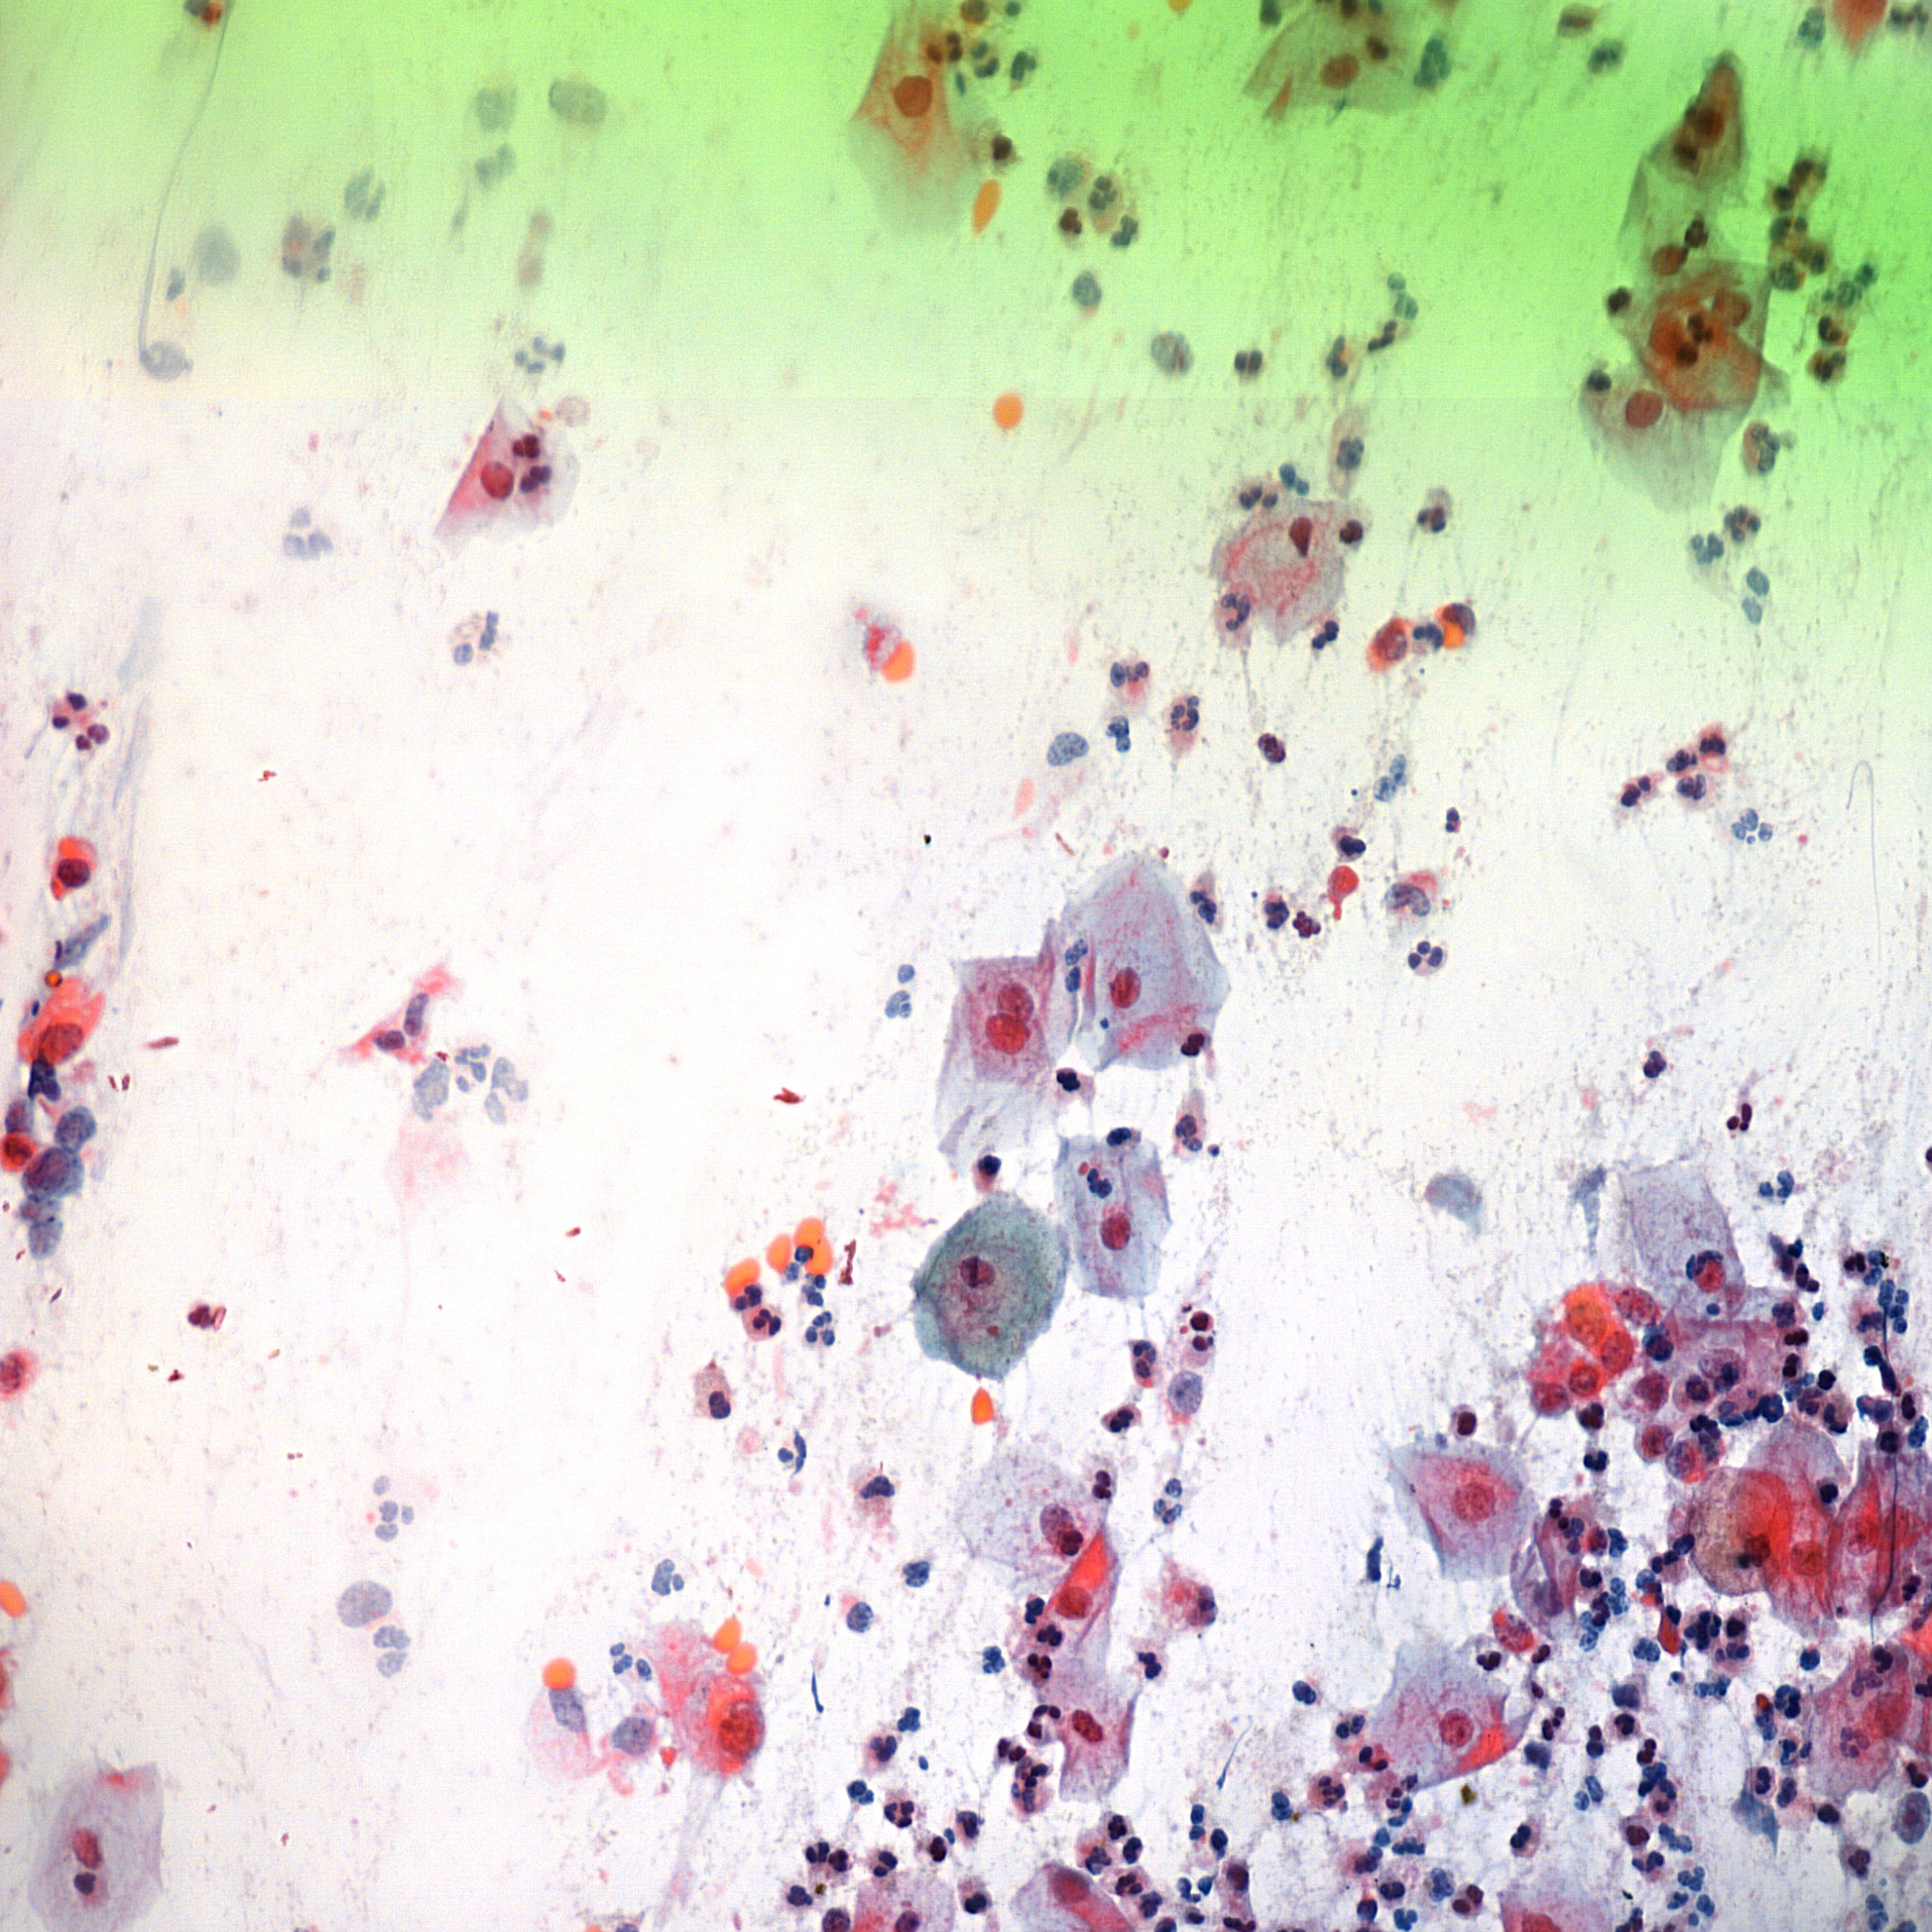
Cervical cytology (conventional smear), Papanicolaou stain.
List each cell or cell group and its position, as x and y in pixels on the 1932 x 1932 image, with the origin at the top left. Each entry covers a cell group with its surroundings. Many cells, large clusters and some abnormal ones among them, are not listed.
1. Not interpretable: x=1692, y=343
2. Not interpretable: x=1285, y=566
3. Abnormal epithelial cells: x=1087, y=995
4. Abnormal epithelial cells: x=53, y=1010
5. Normal cells (NILM): x=1124, y=1192
6. Normal cells (NILM): x=997, y=1294
7. Abnormal epithelial cells: x=1456, y=1505
8. Abnormal epithelial cells: x=1781, y=1542
9. Abnormal epithelial cells: x=704, y=1699
10. Normal cells (NILM): x=1452, y=1719
11. Normal cells (NILM): x=64, y=1884